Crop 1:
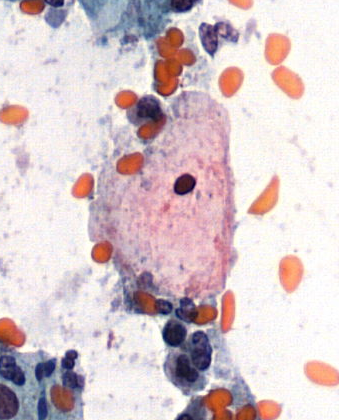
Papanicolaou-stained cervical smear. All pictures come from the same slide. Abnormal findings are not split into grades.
Screening result: negative for intraepithelial lesion or malignancy (NILM)
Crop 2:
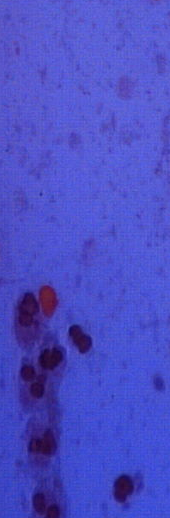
Screening result: unsuitable for assessment